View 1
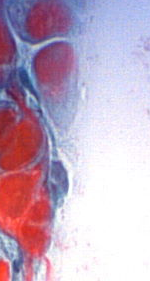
Cervical cytology (conventional smear), Papanicolaou stain.
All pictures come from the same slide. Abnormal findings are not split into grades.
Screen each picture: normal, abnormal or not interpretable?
Classified as not interpretable.
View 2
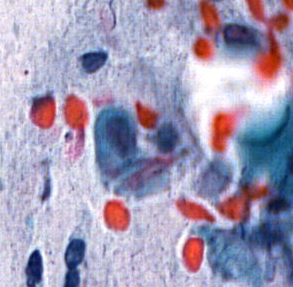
Seen here: normal cells (NILM).